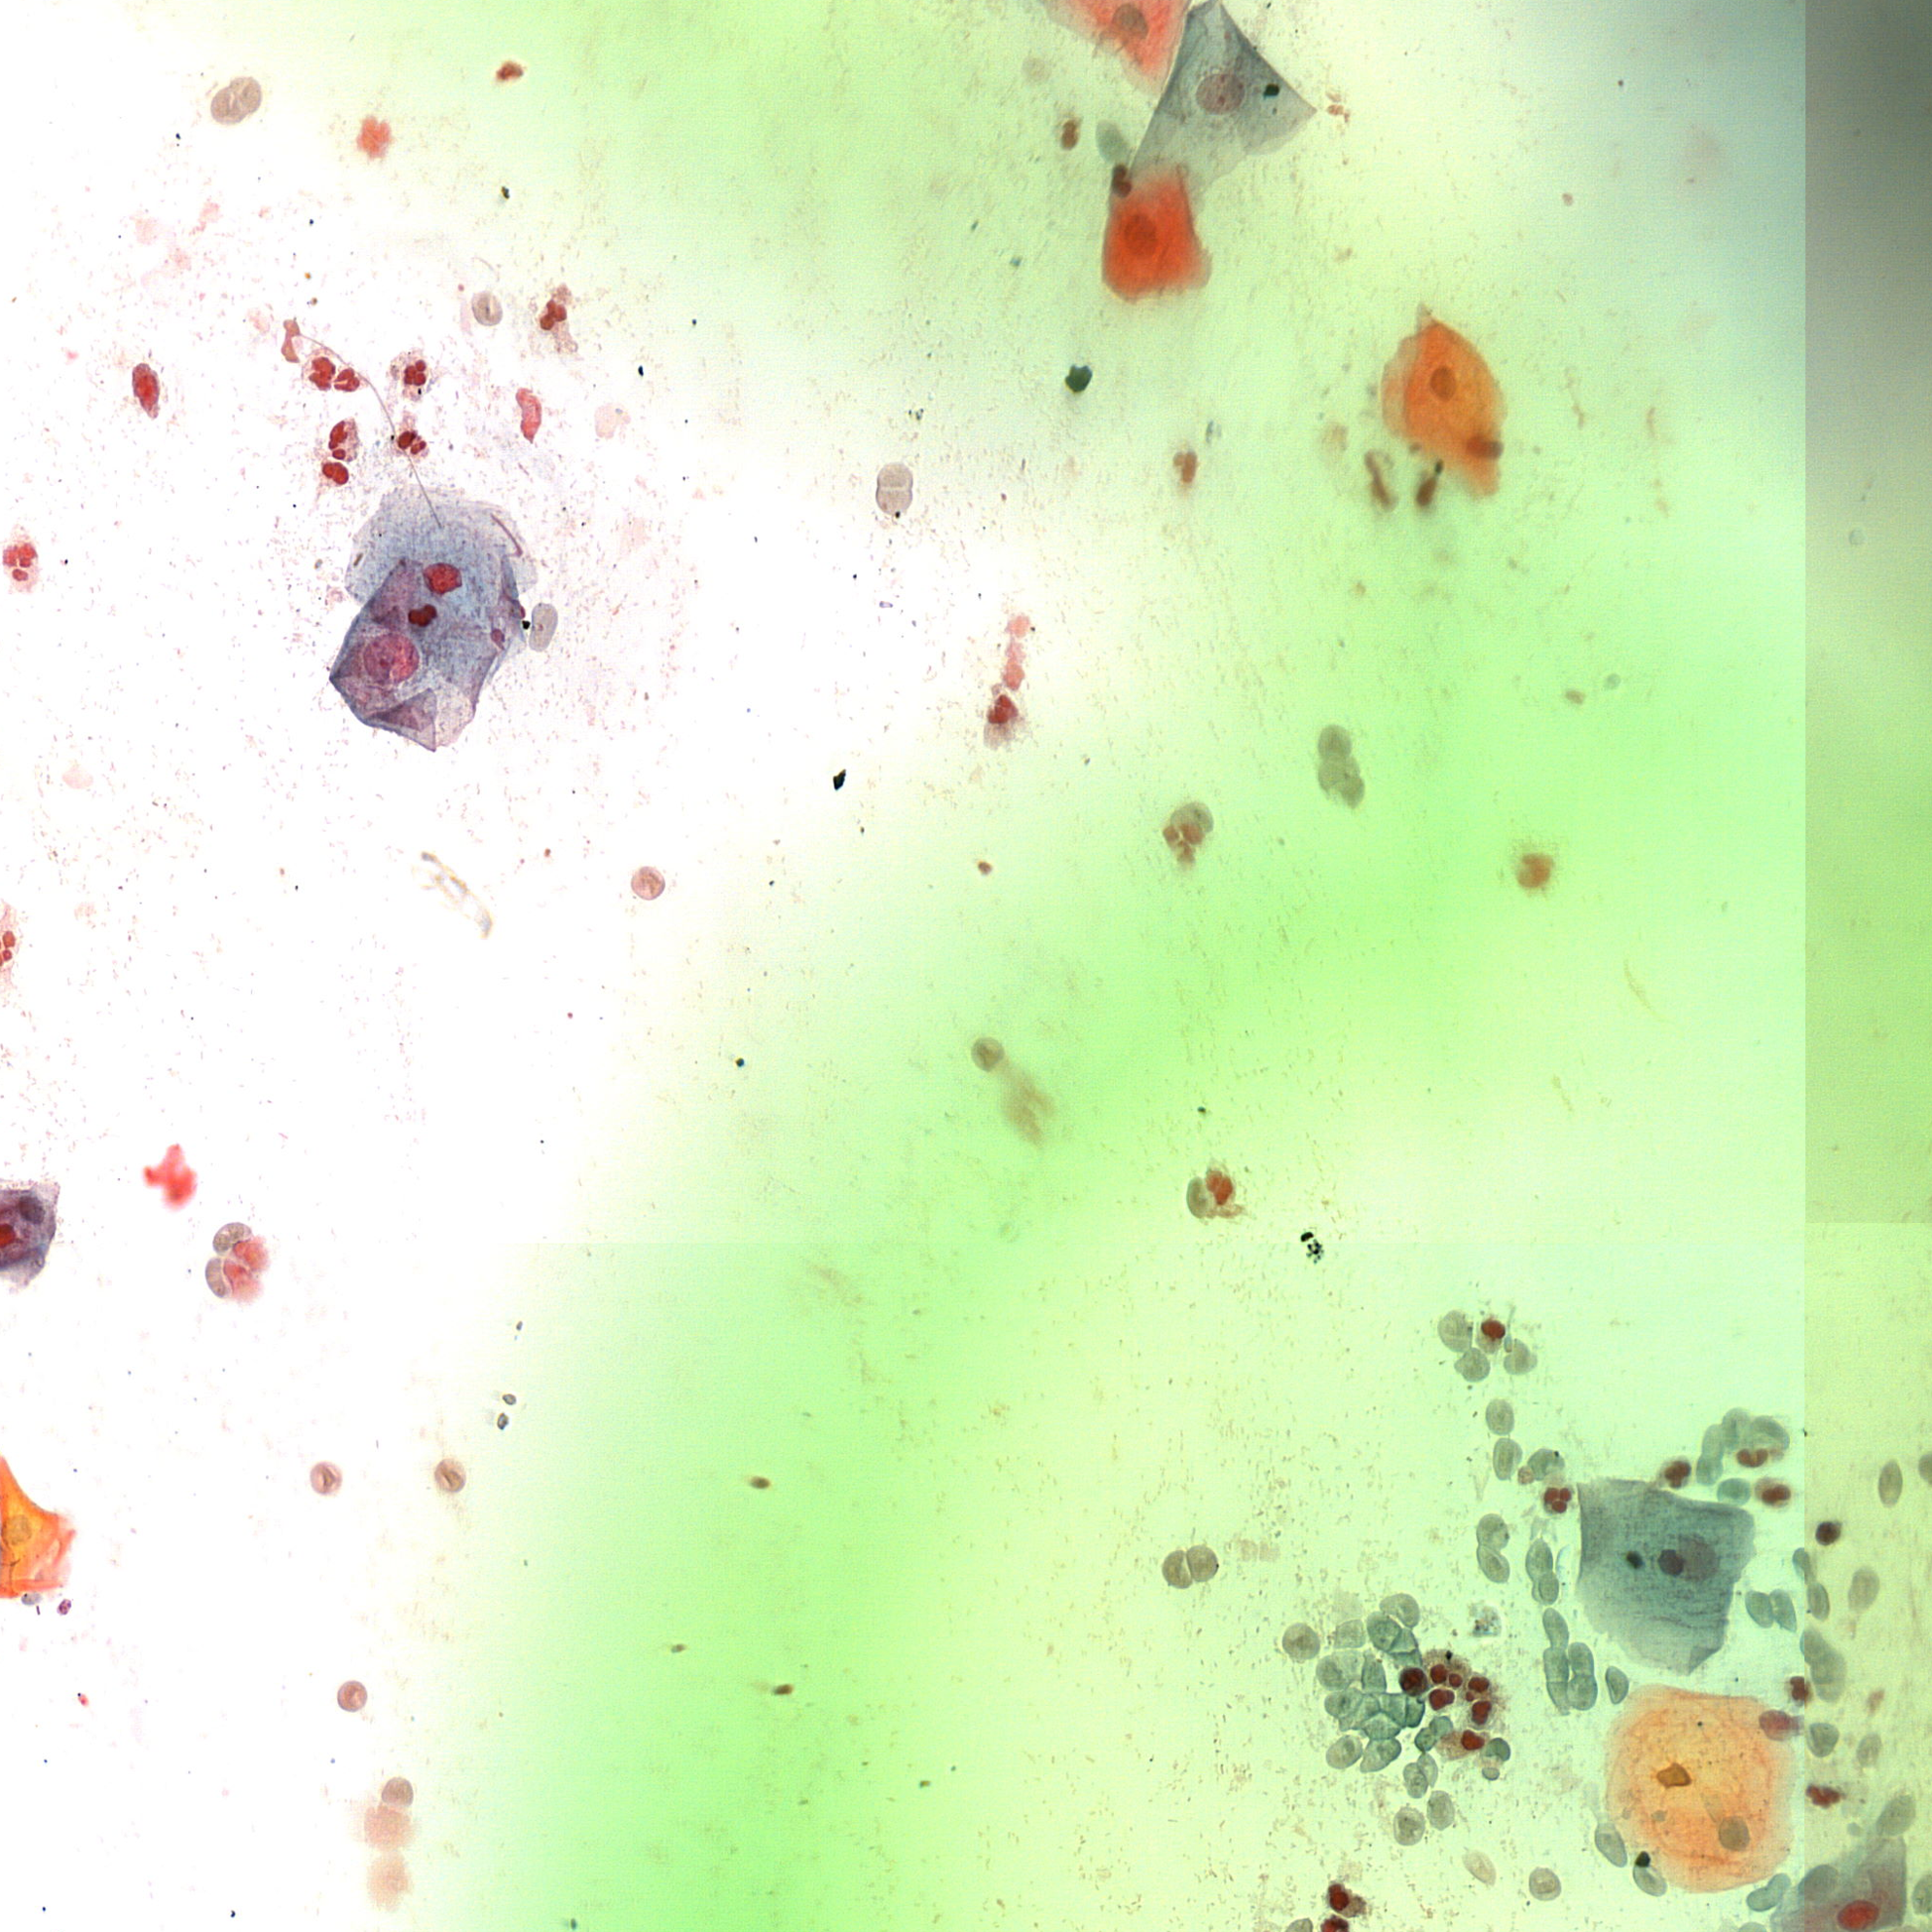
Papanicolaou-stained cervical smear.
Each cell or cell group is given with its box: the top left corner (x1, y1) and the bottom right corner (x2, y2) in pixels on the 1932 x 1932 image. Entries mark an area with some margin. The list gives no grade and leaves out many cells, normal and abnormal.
Normal cells (NILM) at x1=1005, y1=0, x2=1289, y2=143
Normal cells (NILM) at x1=1535, y1=1617, x2=1867, y2=1931